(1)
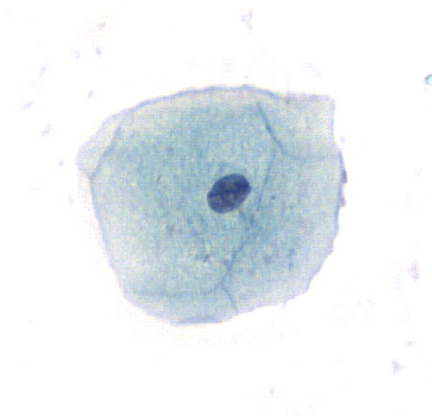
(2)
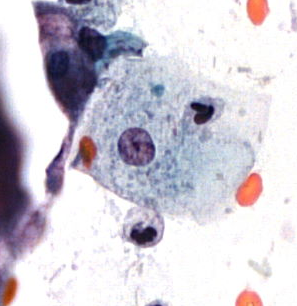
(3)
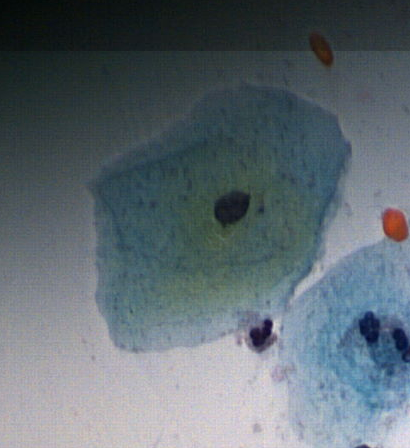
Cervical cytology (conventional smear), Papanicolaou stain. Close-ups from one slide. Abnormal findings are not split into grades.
Image 1: normal, NILM
Image 2: normal, NILM
Image 3: normal, NILM